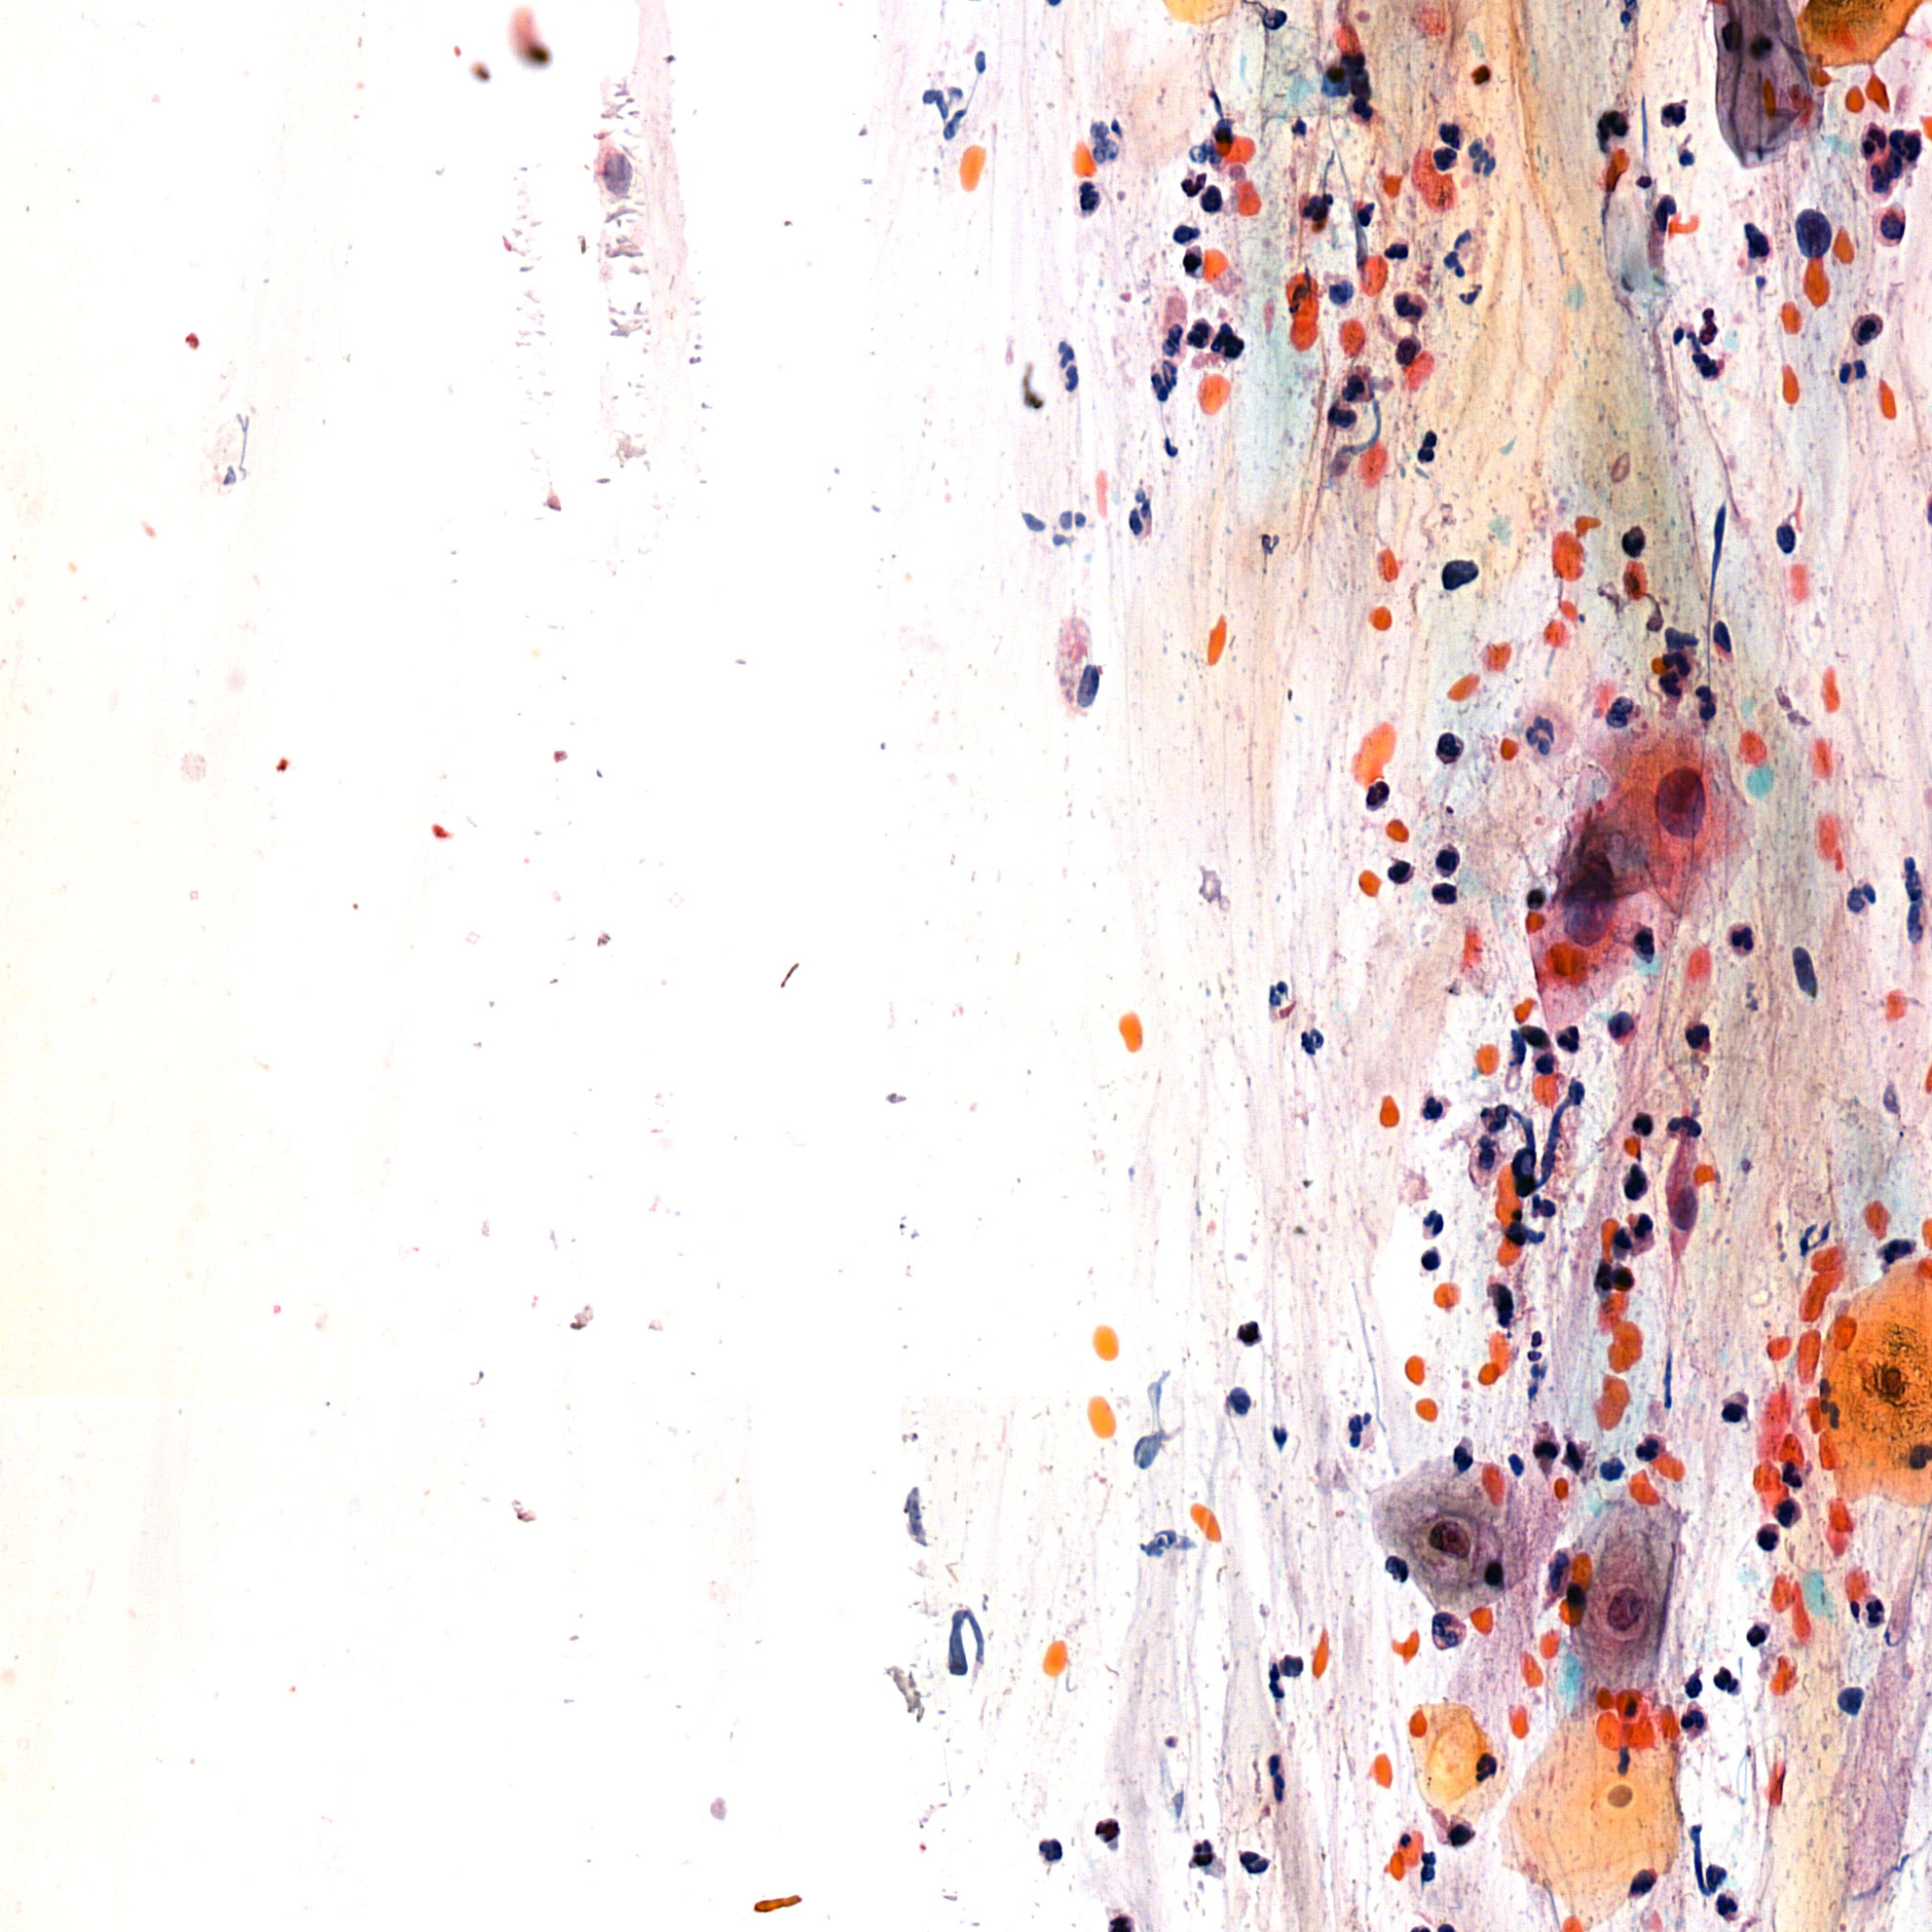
Conventional Pap smear, Papanicolaou stain, scanned with a 20x objective.
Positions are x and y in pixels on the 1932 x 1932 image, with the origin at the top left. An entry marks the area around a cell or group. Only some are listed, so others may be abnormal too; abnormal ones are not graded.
Abnormal cells (epithelial cell abnormality): x=1663, y=813
Negative for intraepithelial lesion or malignancy (NILM): x=1771, y=81; x=1466, y=1538; x=1627, y=1597